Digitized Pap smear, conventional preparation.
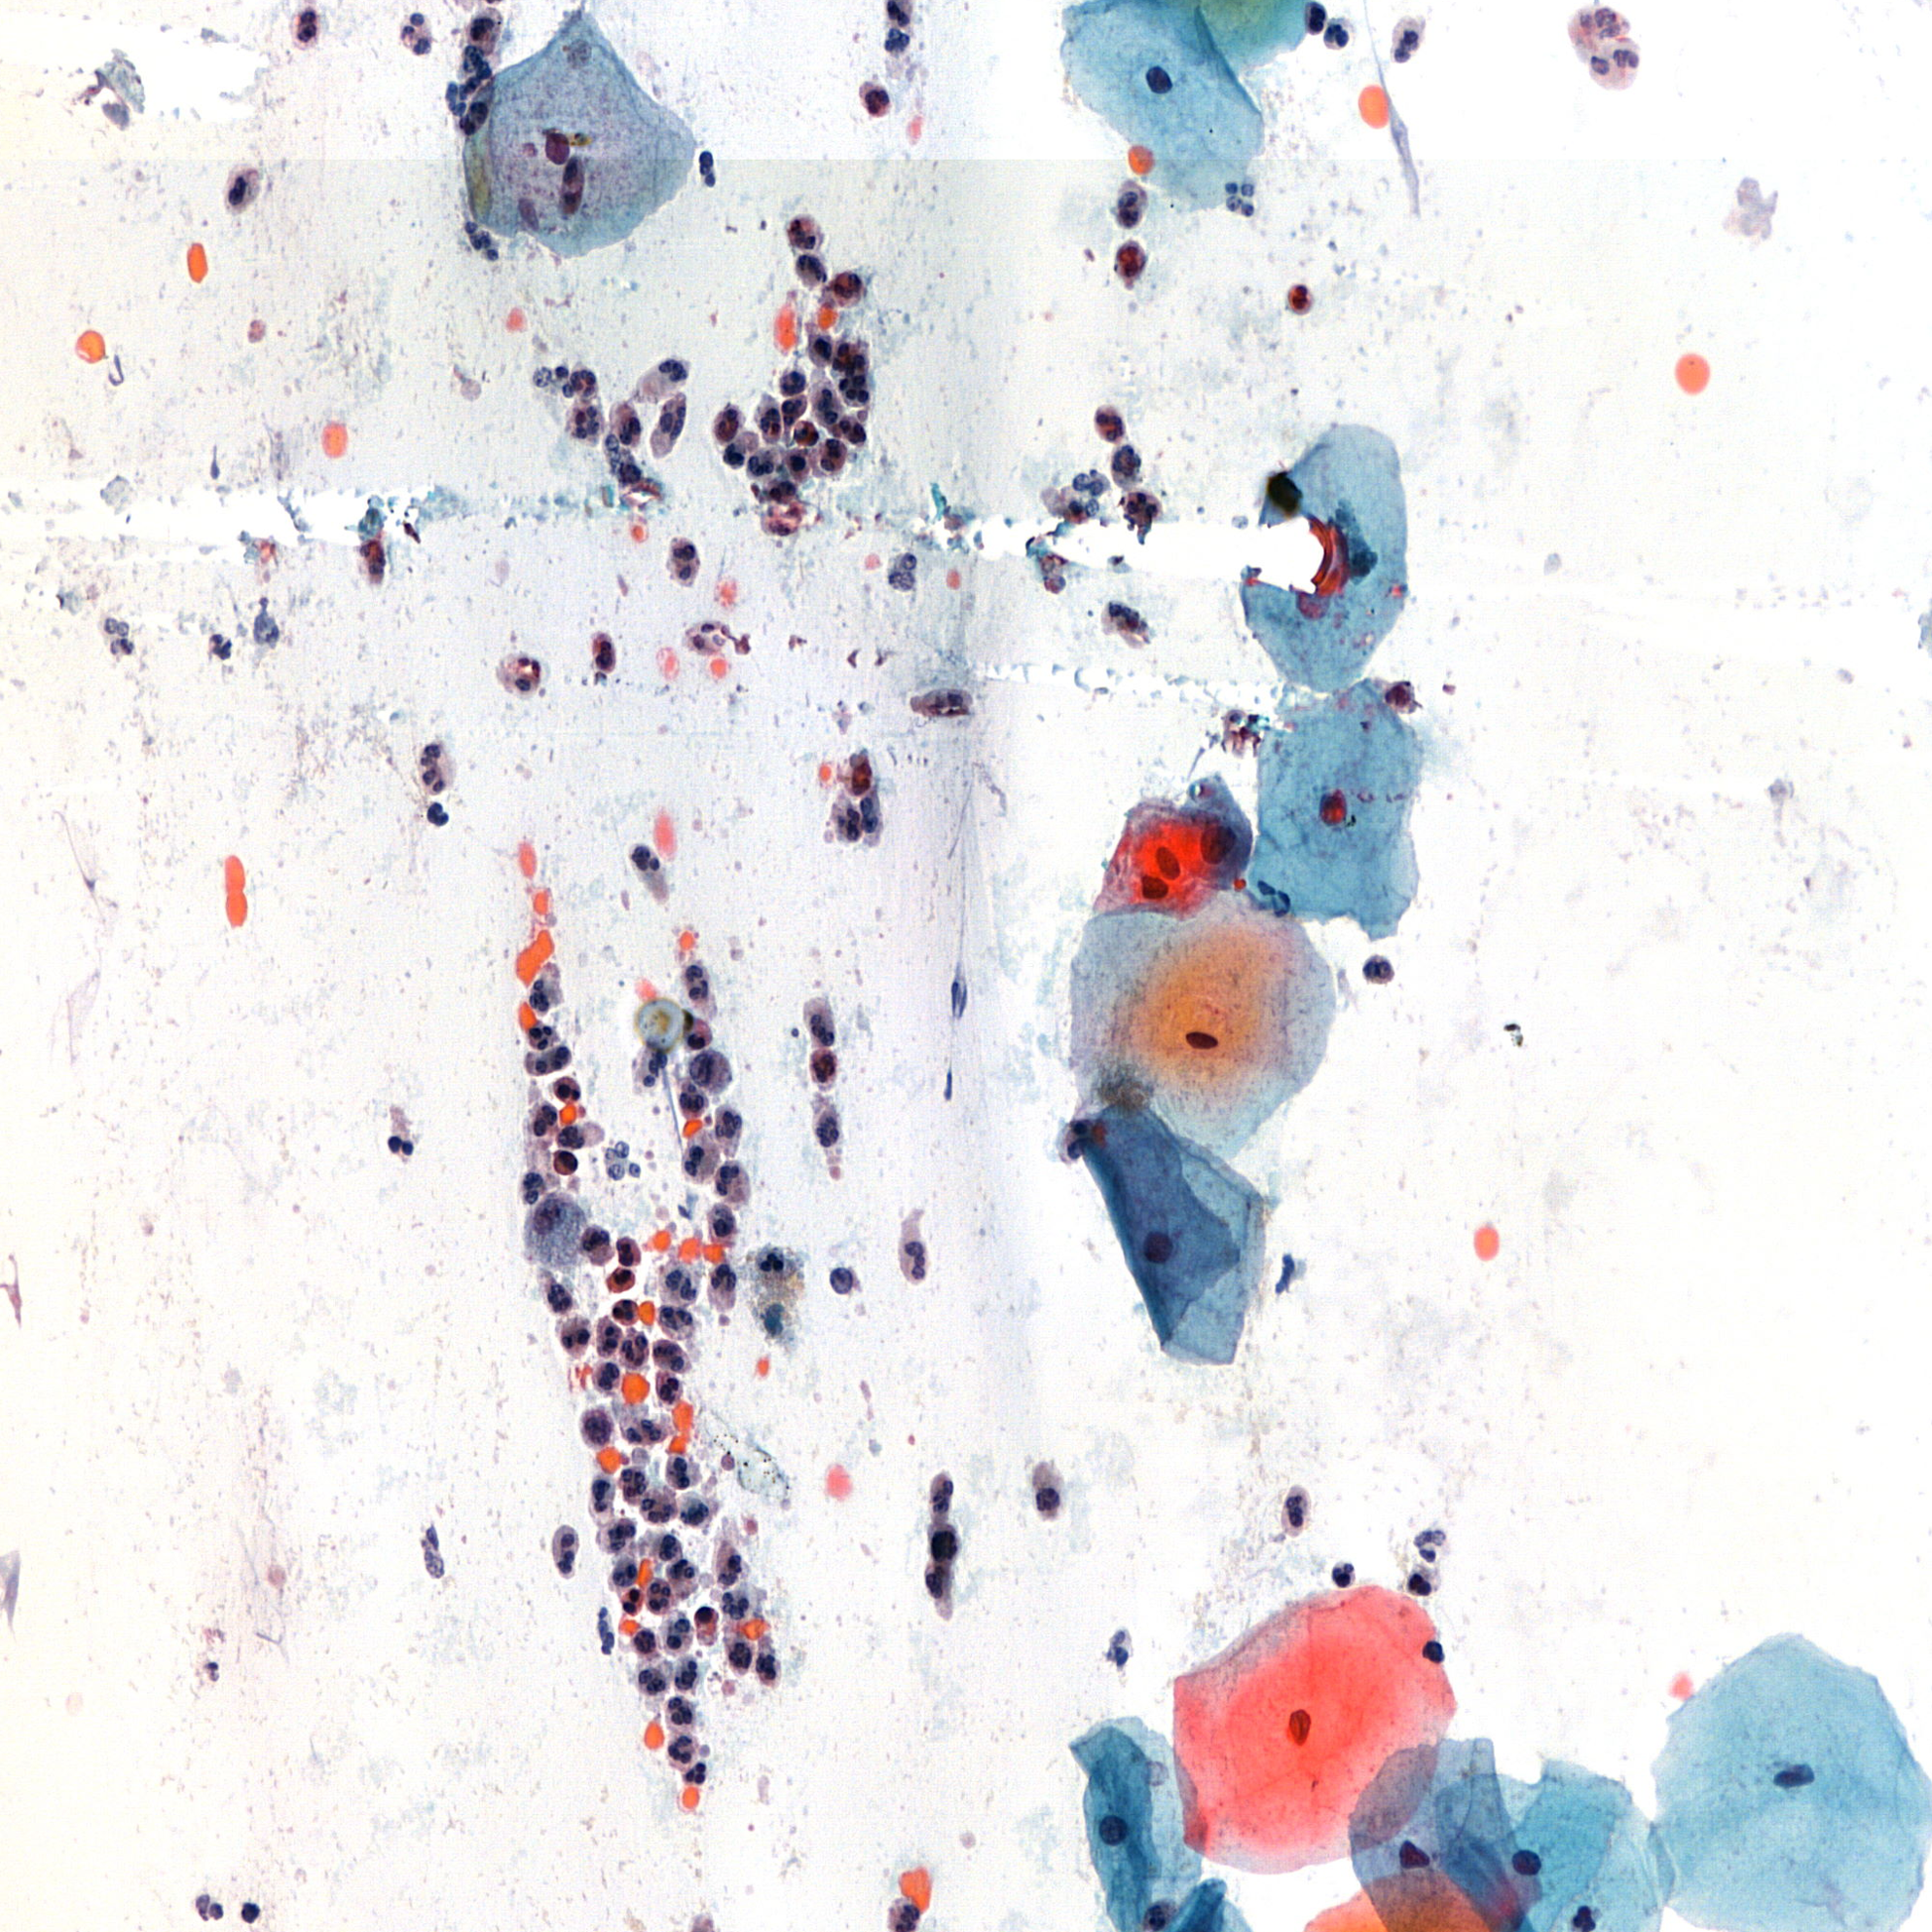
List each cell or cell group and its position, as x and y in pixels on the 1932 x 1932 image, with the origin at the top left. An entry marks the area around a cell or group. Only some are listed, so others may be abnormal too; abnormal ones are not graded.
- x=1185, y=139: normal, NILM
- x=565, y=168: normal, NILM
- x=1171, y=1240: normal, NILM
- x=1750, y=1735: normal, NILM